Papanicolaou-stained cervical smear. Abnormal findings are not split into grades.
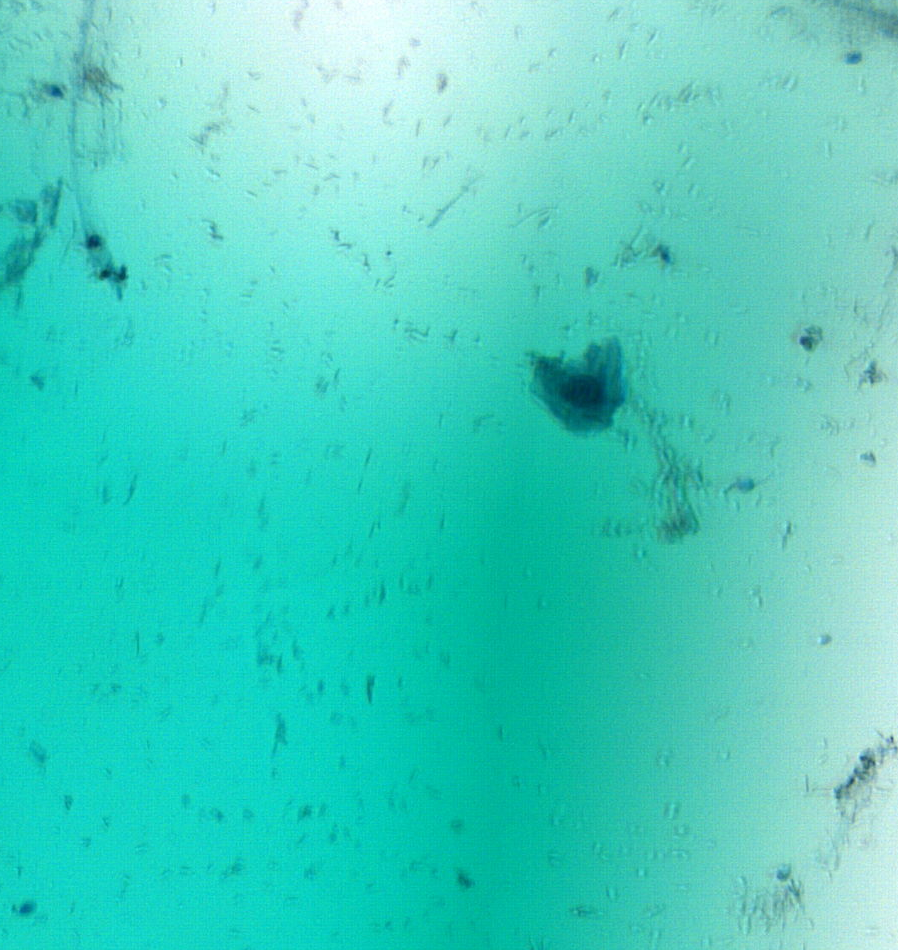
Not suitable for evaluation.